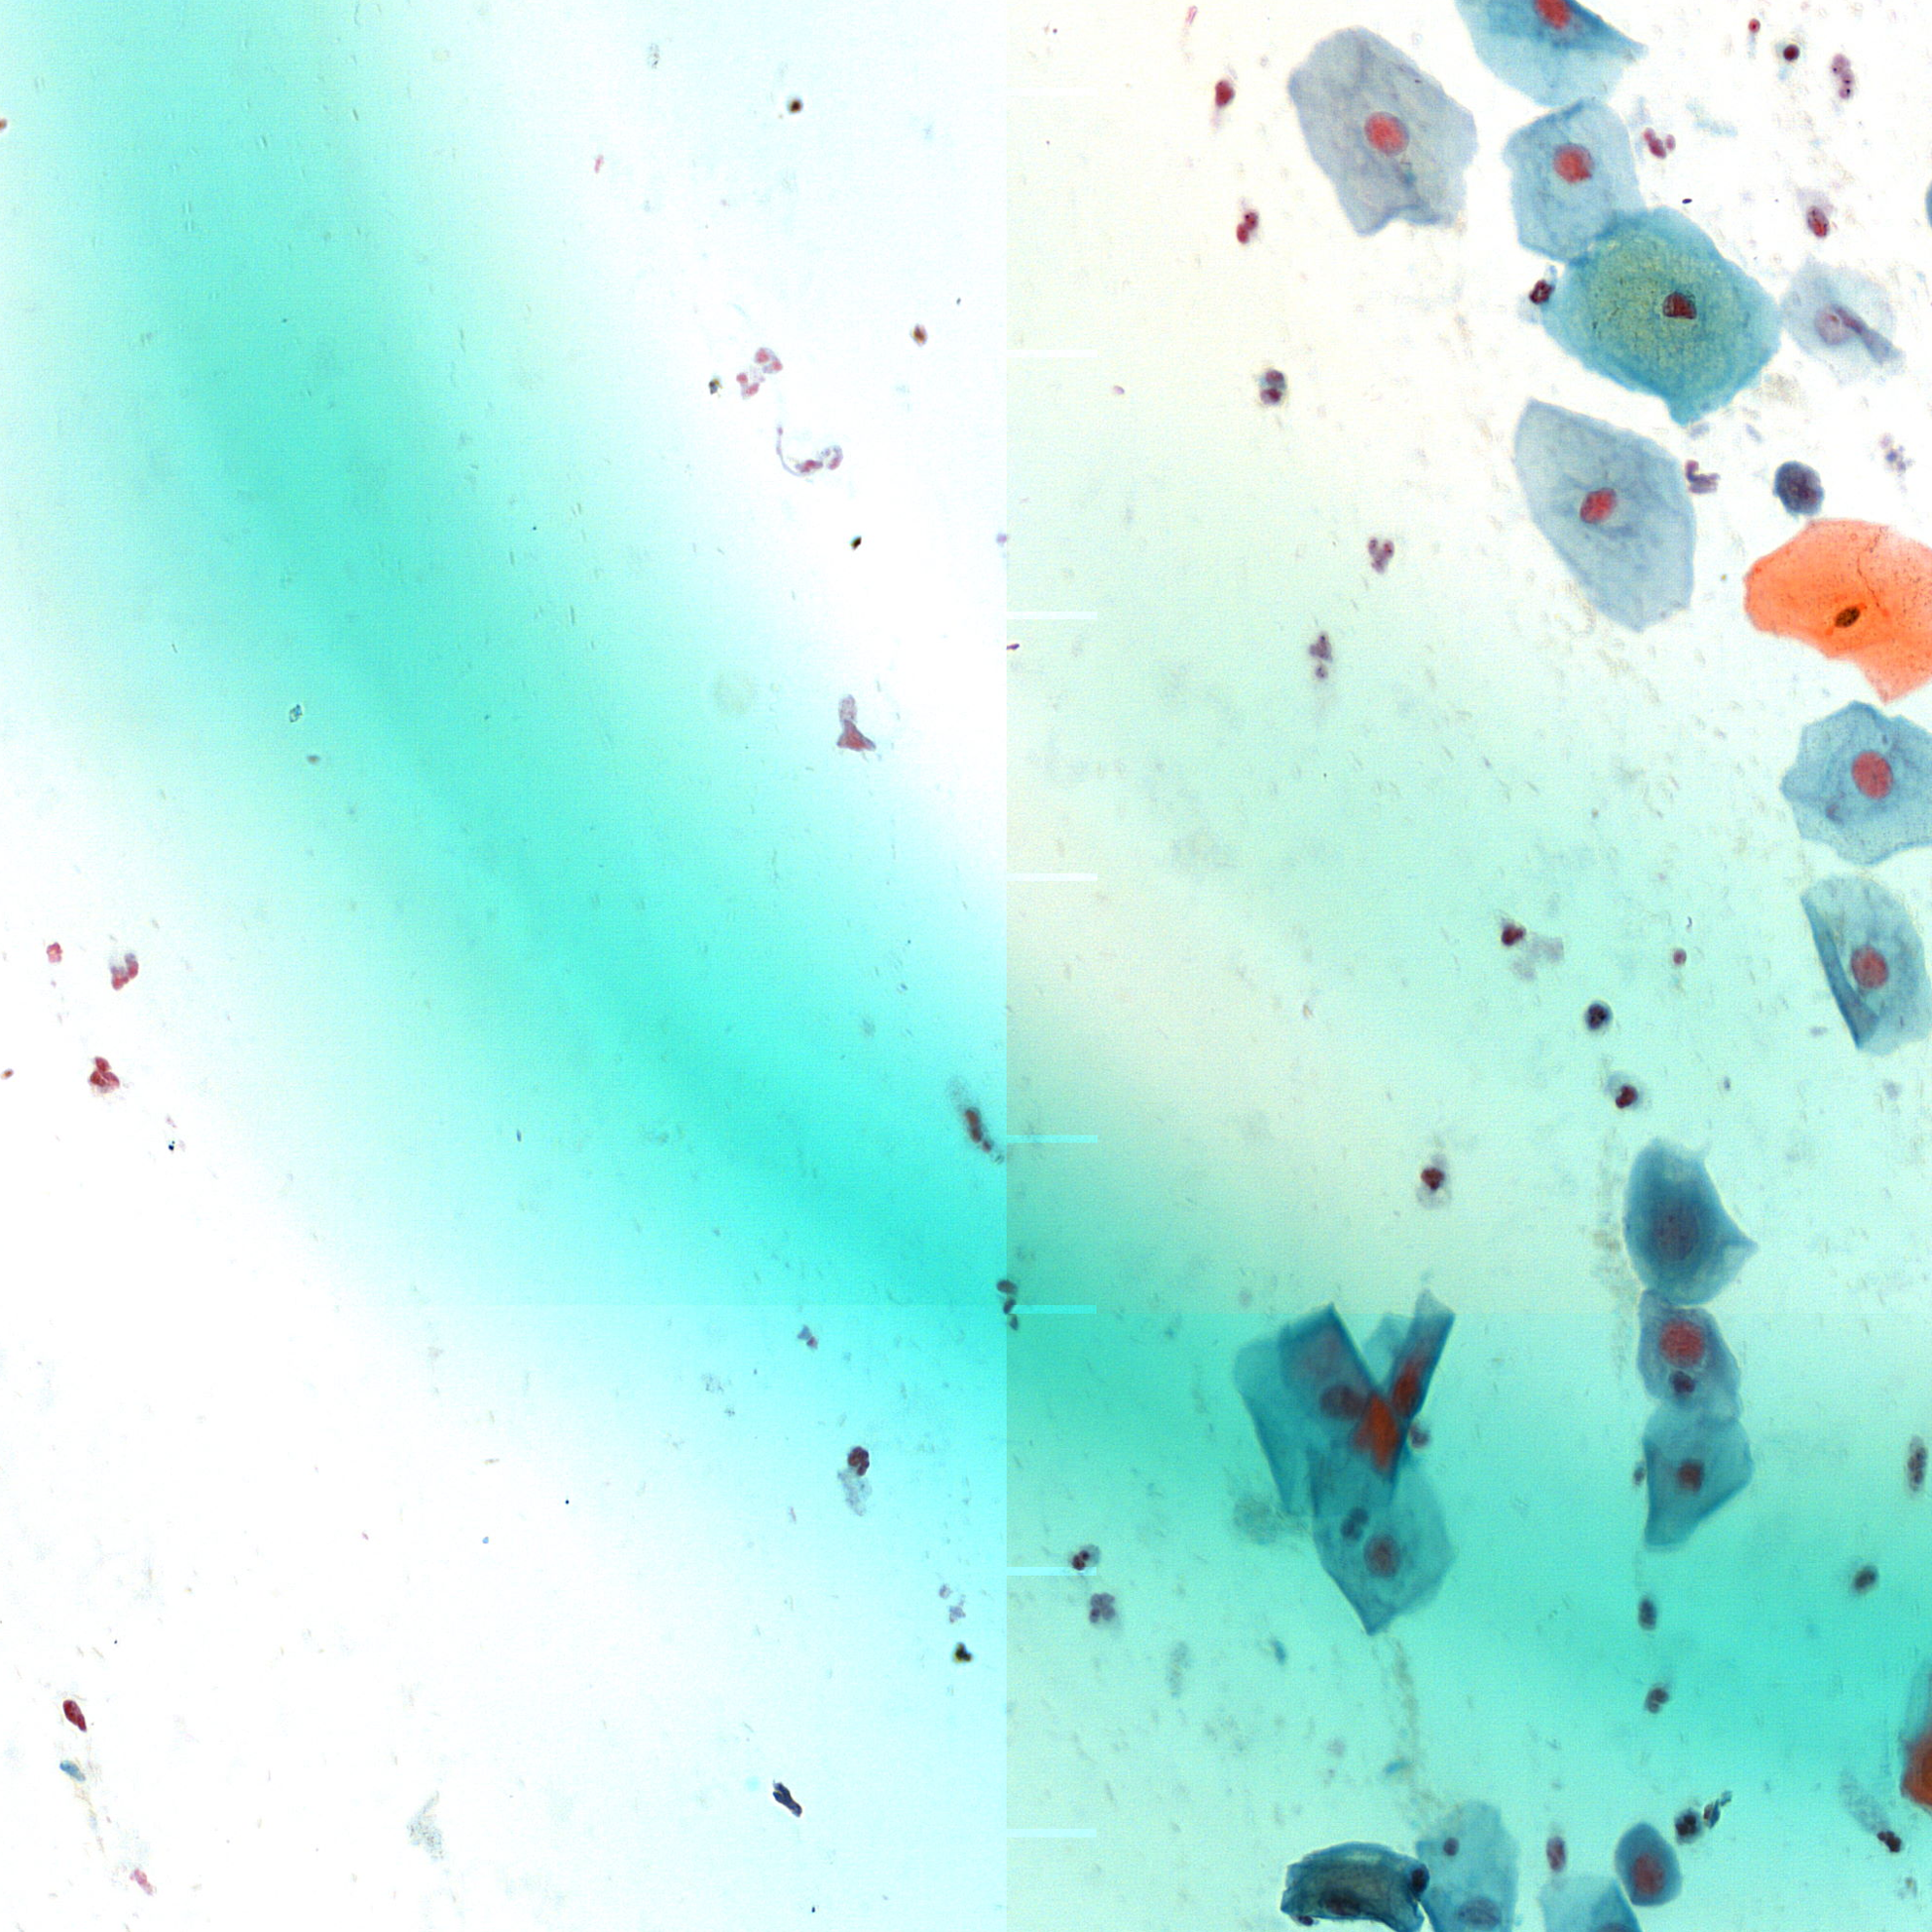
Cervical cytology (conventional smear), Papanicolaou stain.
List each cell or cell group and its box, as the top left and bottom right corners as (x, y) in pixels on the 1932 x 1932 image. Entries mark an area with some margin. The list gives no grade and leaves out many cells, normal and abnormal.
- (1534, 1058), (1826, 1392): abnormal cells (epithelial cell abnormality)